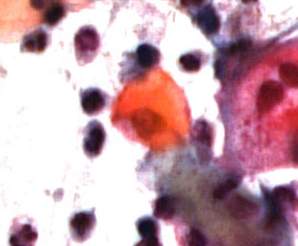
Digitized Pap smear, conventional preparation.
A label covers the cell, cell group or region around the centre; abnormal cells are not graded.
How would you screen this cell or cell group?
Seen here: abnormal epithelial cells.